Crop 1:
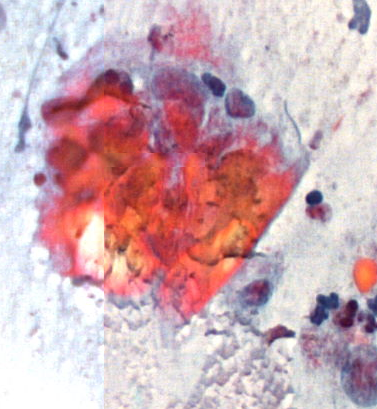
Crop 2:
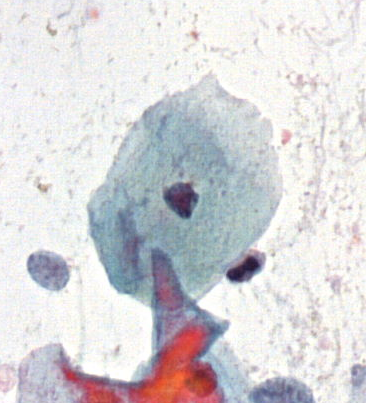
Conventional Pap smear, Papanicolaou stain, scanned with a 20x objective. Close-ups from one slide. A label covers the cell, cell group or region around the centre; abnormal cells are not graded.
Crop 1: unsuitable for assessment
Crop 2: unsuitable for assessment